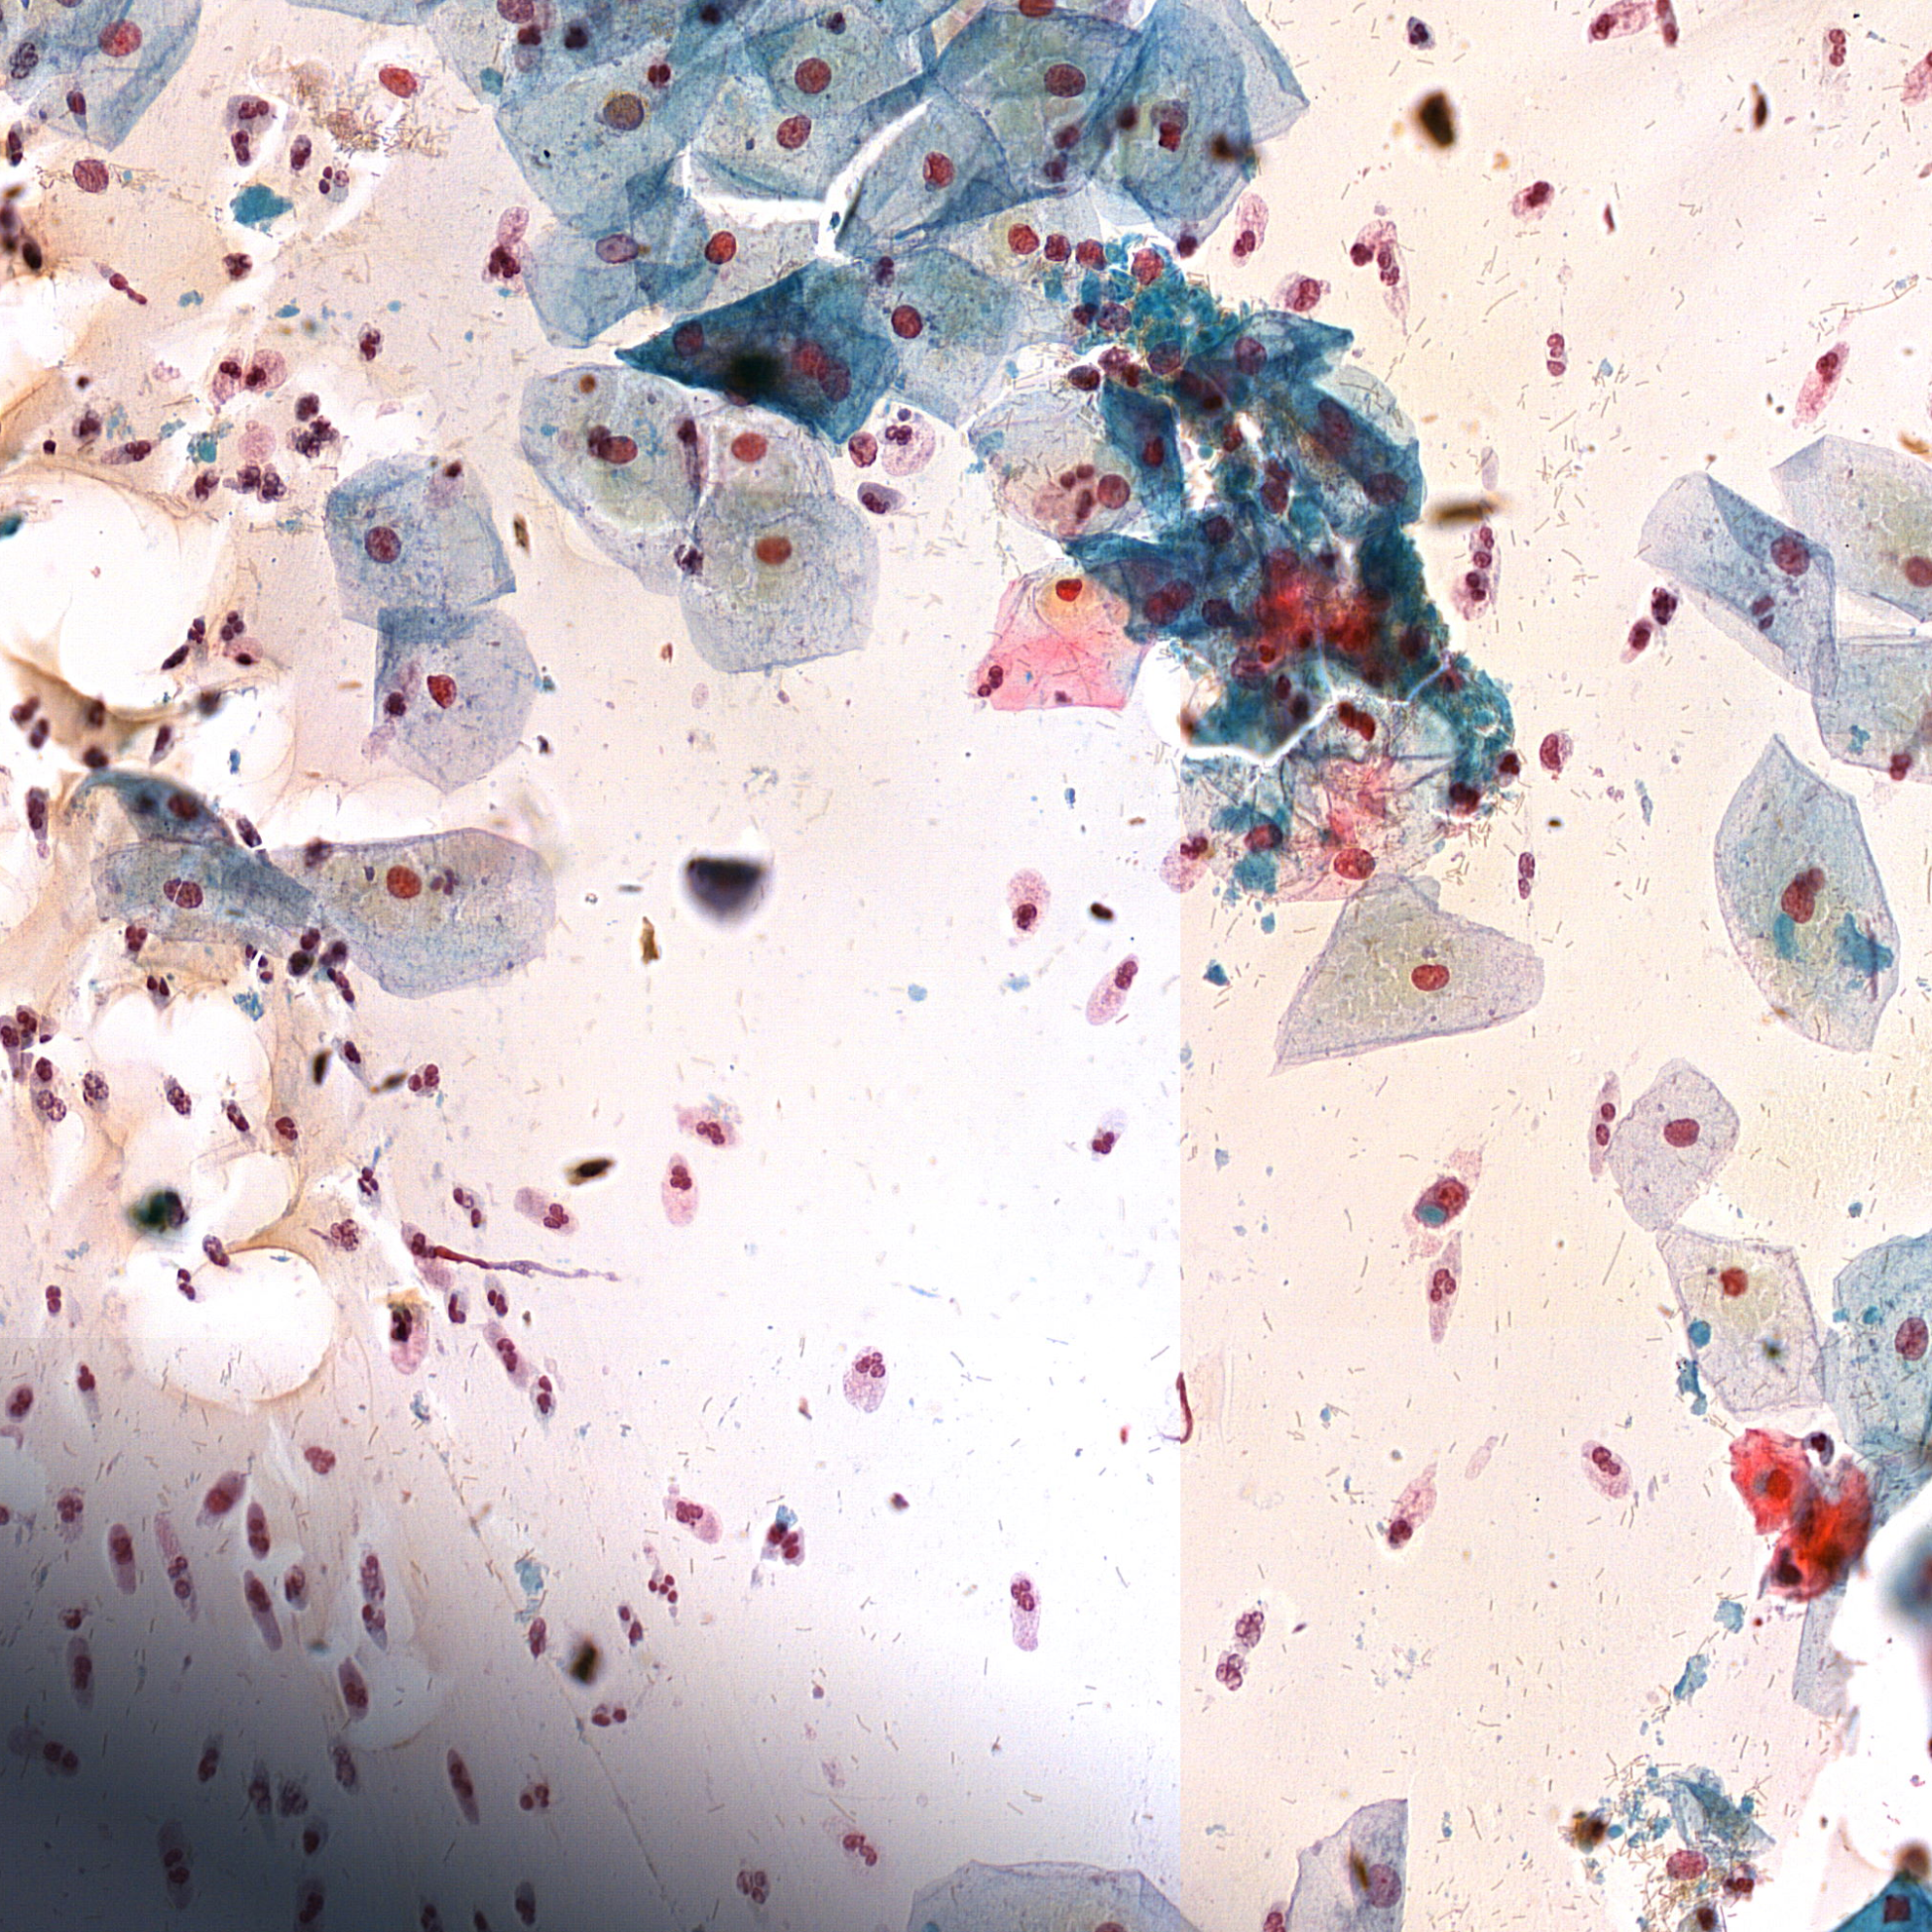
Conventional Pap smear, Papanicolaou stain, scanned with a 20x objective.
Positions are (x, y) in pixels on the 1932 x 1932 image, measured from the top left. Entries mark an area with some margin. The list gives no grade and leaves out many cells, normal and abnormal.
- (969, 206): normal cells (NILM)
- (892, 335): normal cells (NILM)
- (1136, 436): normal cells (NILM)
- (1062, 610): normal cells (NILM)
- (251, 637): normal cells (NILM)
- (1323, 799): not interpretable